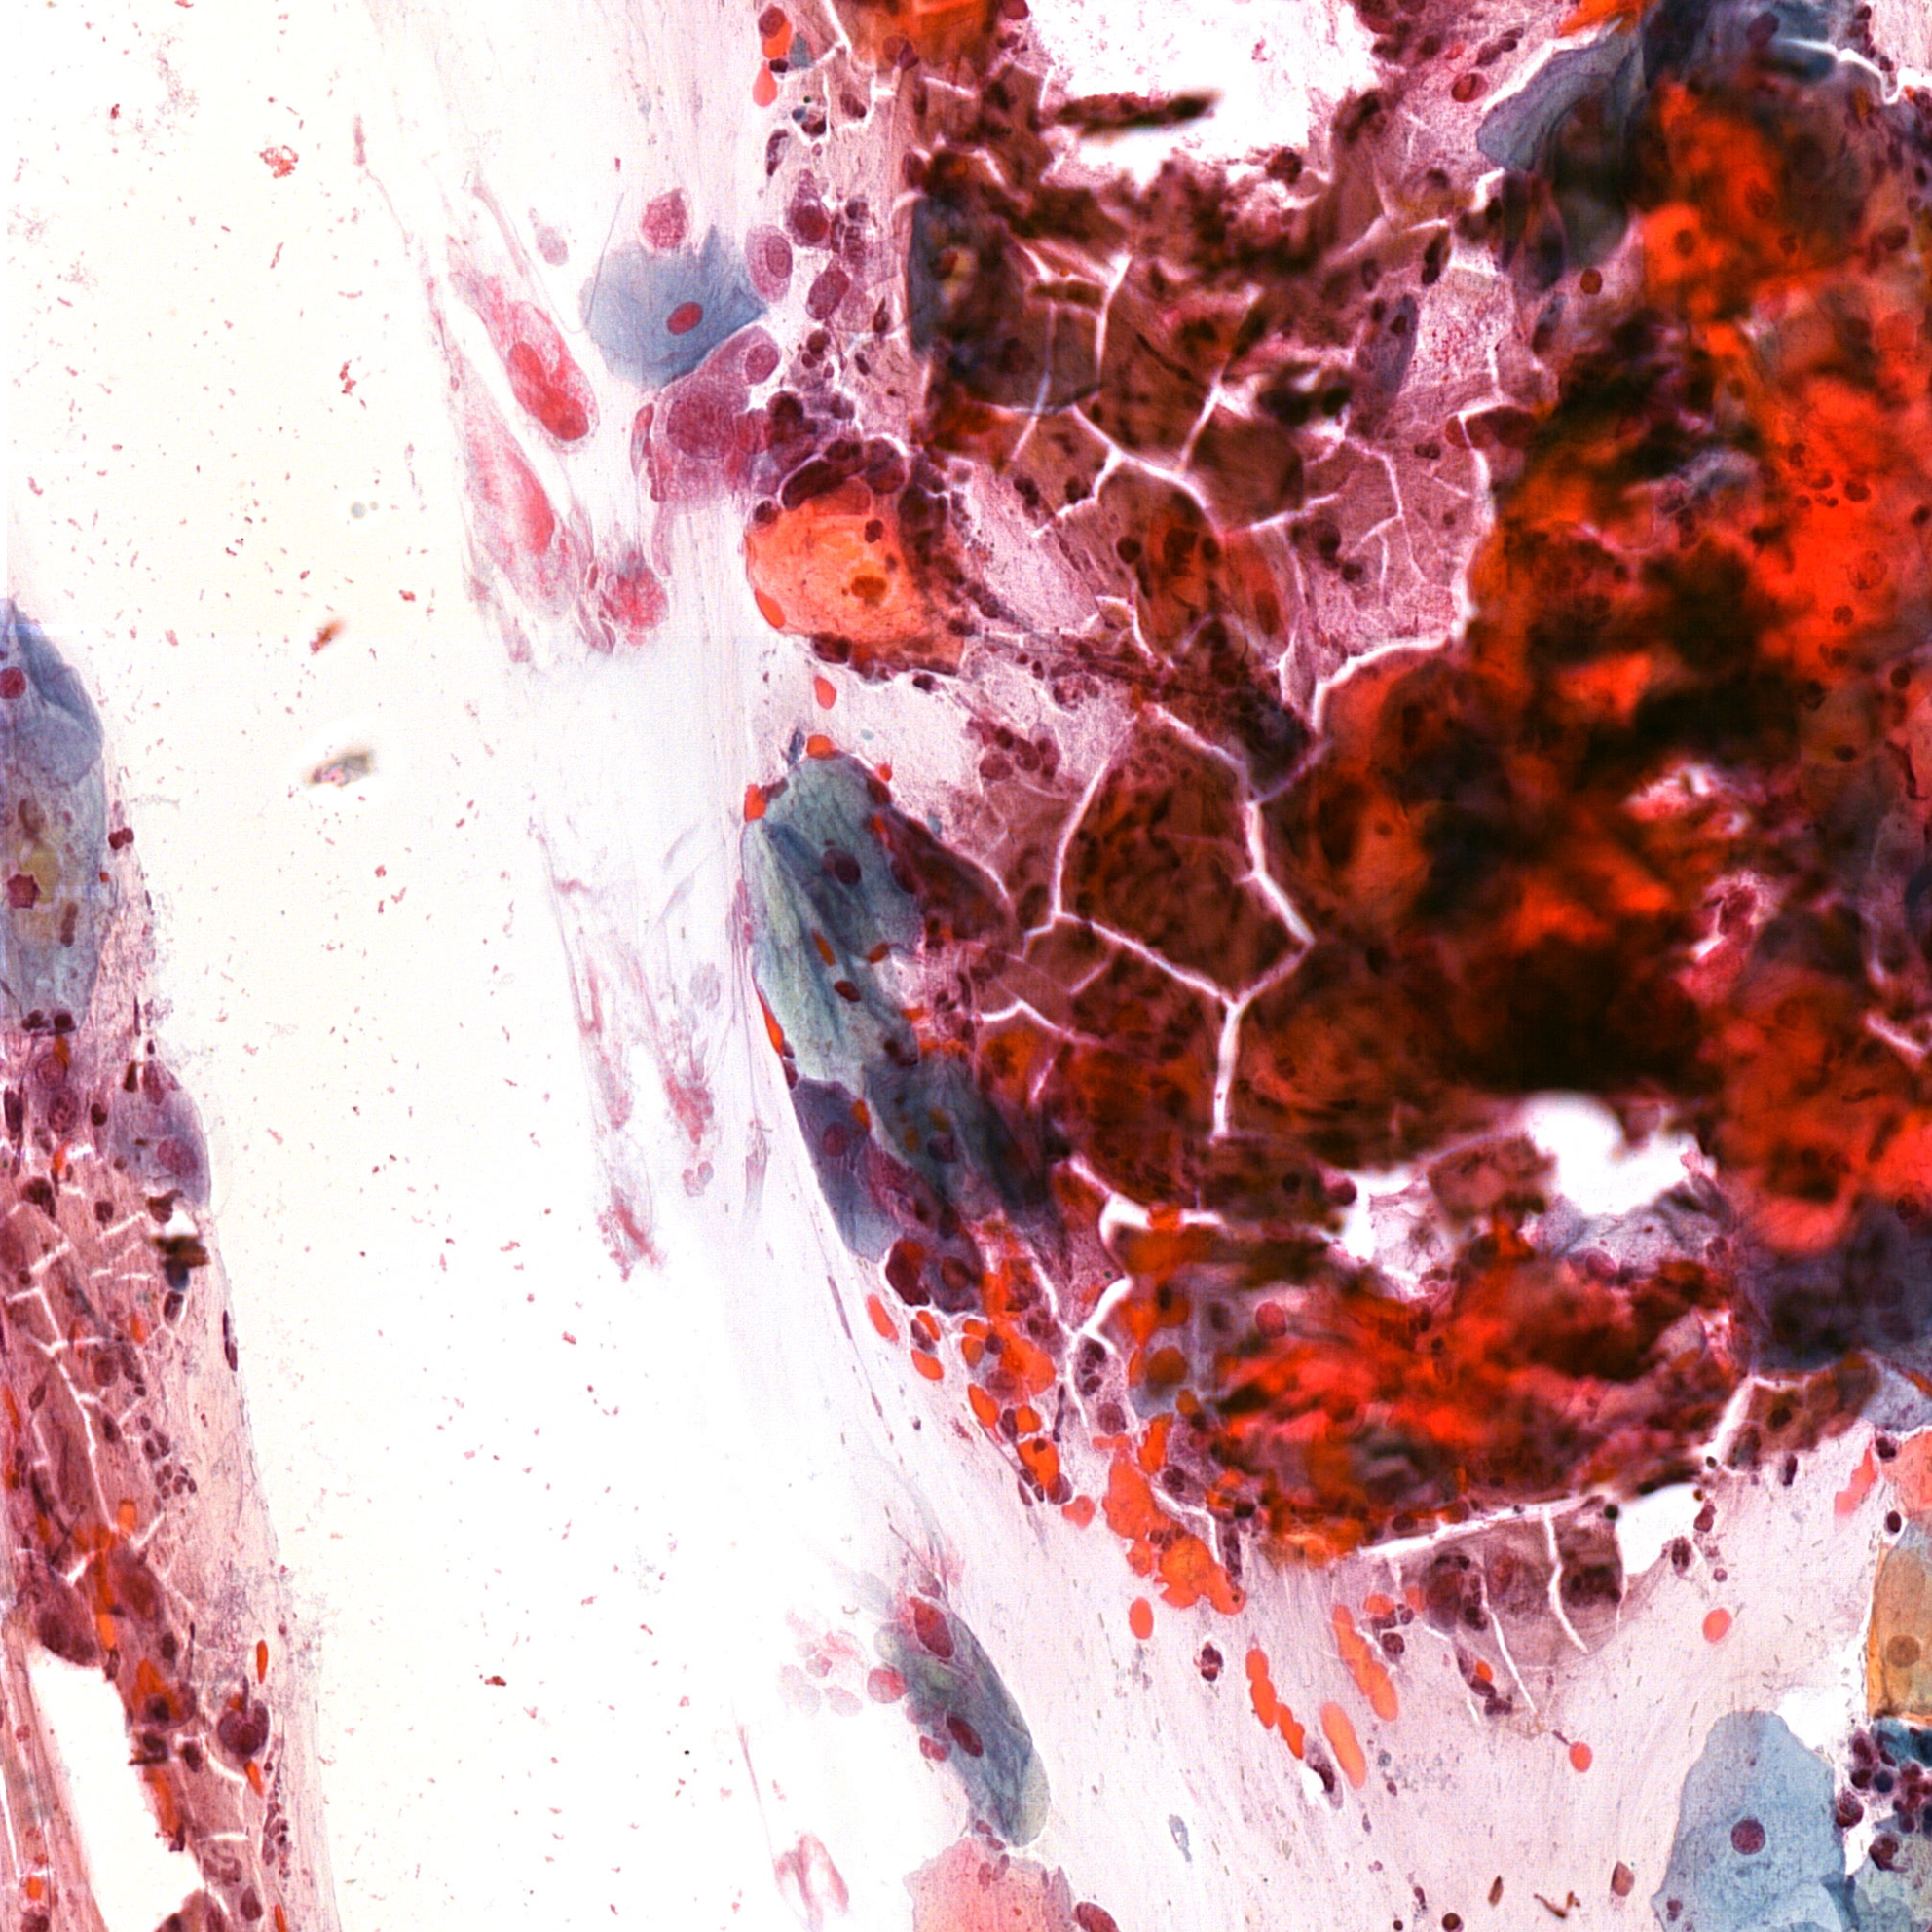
Conventional Pap smear, Papanicolaou stain, scanned with a 20x objective.
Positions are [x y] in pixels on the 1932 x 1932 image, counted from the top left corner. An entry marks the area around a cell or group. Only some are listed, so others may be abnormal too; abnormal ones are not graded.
Normal cells (NILM): [69 827]; [822 858]; [1909 1612]
Unsuitable for assessment: [985 1899]